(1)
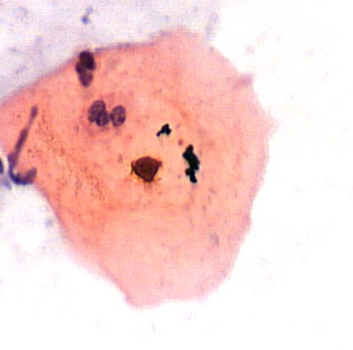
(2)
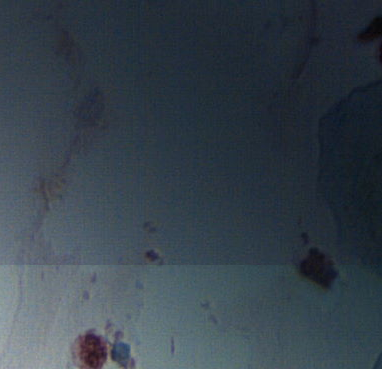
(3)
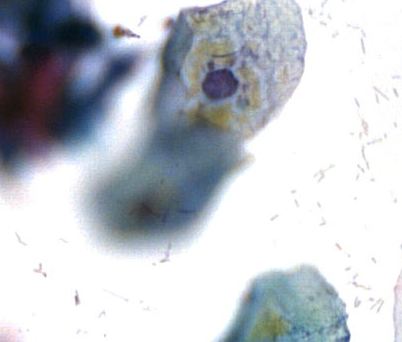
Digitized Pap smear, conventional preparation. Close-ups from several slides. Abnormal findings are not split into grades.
Image 1: negative for intraepithelial lesion or malignancy (NILM)
Image 2: not suitable for evaluation
Image 3: not suitable for evaluation